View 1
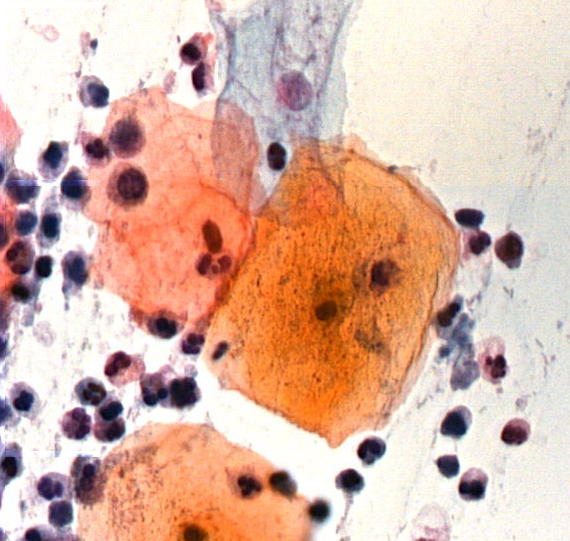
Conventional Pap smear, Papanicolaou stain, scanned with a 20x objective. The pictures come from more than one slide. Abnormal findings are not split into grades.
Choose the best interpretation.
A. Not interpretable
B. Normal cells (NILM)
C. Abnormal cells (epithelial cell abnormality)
B. Normal cells (NILM)
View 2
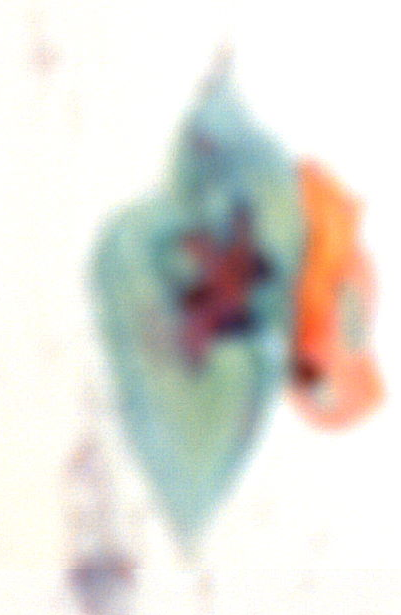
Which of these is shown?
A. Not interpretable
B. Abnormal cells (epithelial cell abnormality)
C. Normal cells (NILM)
A. Not interpretable
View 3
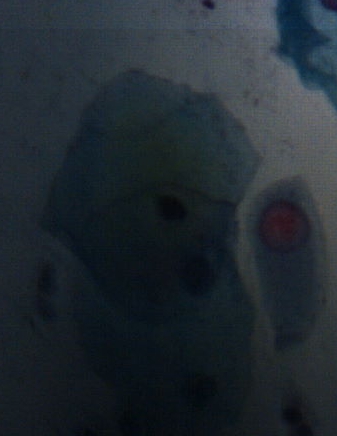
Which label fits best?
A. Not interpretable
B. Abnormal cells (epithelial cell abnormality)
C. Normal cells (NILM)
A. Not interpretable